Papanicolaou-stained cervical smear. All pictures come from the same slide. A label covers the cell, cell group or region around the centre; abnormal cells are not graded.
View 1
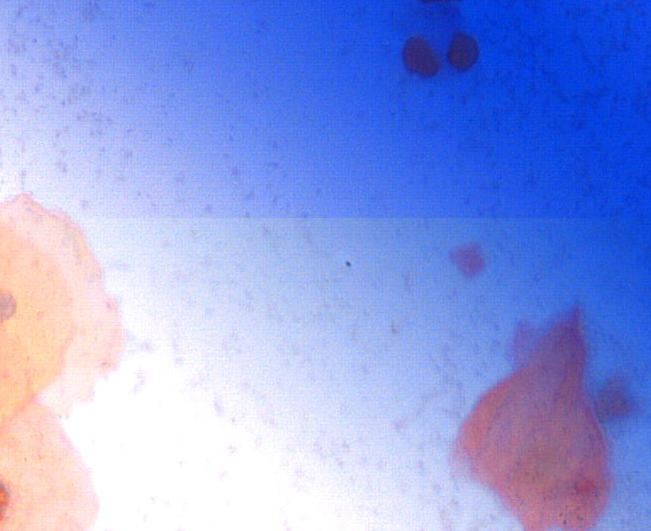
{"screening_result": "not interpretable"}
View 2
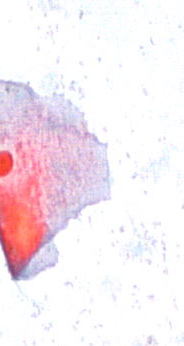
{"screening_result": "not interpretable"}
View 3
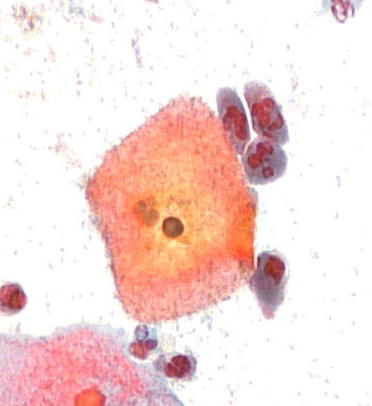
{"screening_result": "normal cells (NILM)"}
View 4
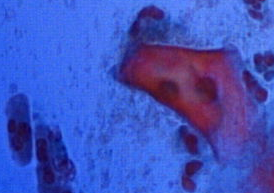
{"screening_result": "not interpretable"}
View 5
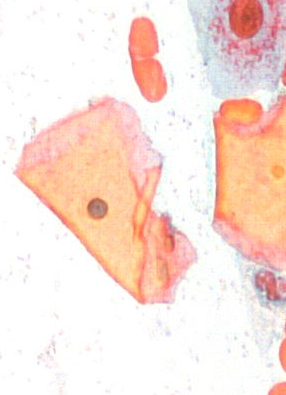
{"screening_result": "normal cells (NILM)"}
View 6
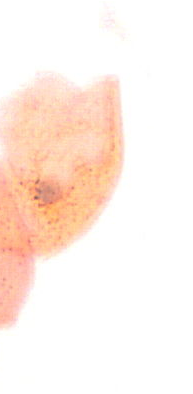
{"screening_result": "not interpretable"}